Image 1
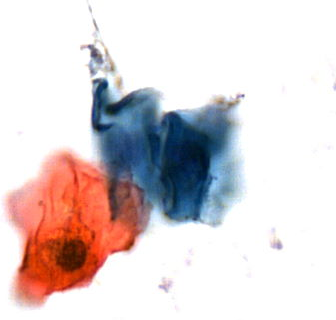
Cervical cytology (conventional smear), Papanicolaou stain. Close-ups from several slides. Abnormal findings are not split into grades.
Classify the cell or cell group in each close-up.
Read as unsuitable for assessment.
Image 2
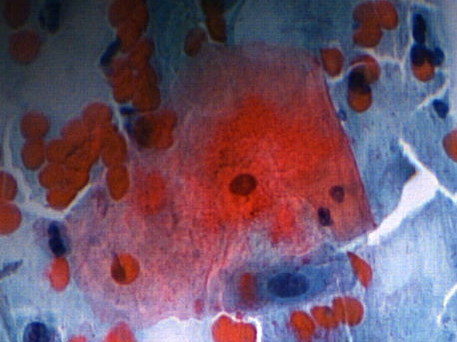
Seen here: normal cells (NILM).
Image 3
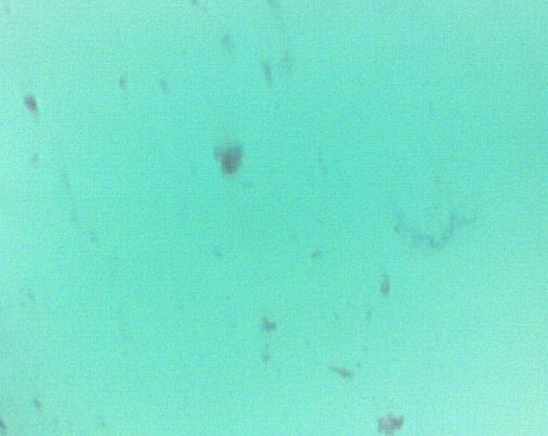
Unsuitable for assessment.
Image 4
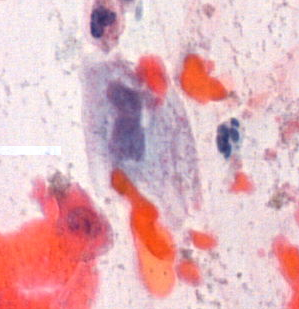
Abnormal epithelial cells.
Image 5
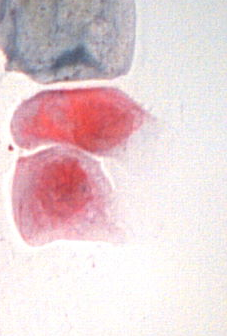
Seen here: abnormal epithelial cells.